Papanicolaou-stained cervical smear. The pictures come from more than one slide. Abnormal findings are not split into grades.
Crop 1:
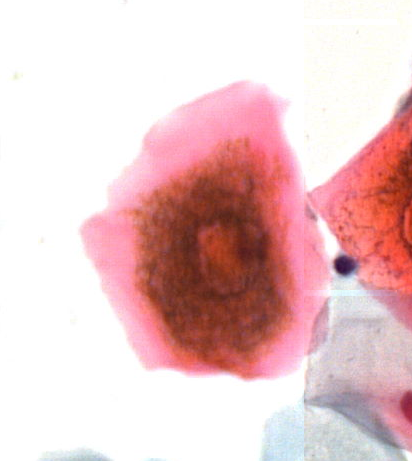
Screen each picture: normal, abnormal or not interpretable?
Seen here: not suitable for evaluation.
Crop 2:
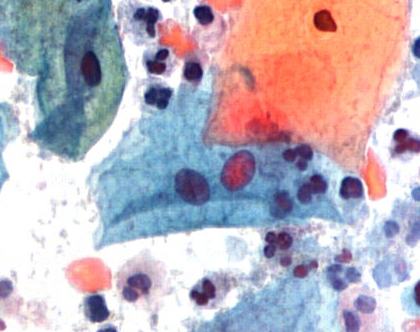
Negative for intraepithelial lesion or malignancy (NILM).
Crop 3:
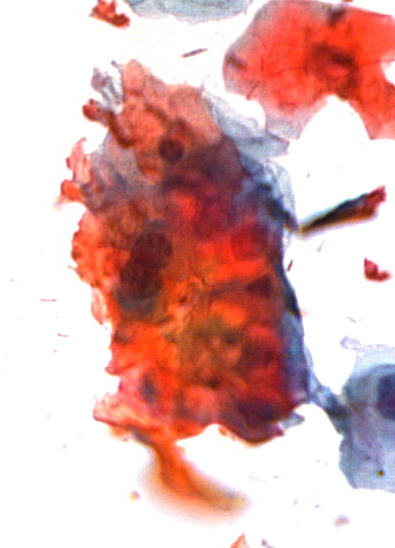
Epithelial cell abnormality.
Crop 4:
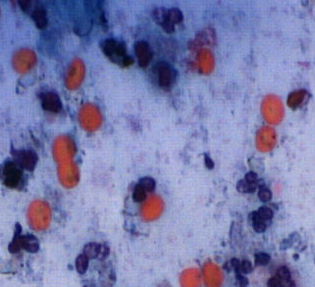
Interpretation: not suitable for evaluation.